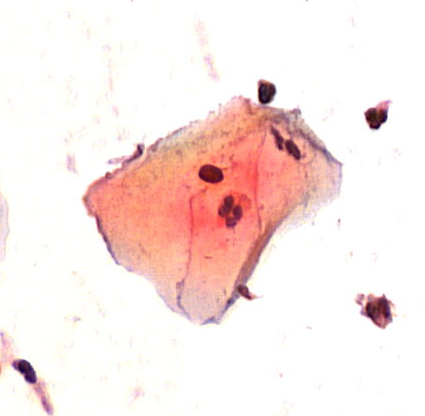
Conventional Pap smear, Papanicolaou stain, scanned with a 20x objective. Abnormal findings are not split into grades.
Interpretation: normal cells (NILM).